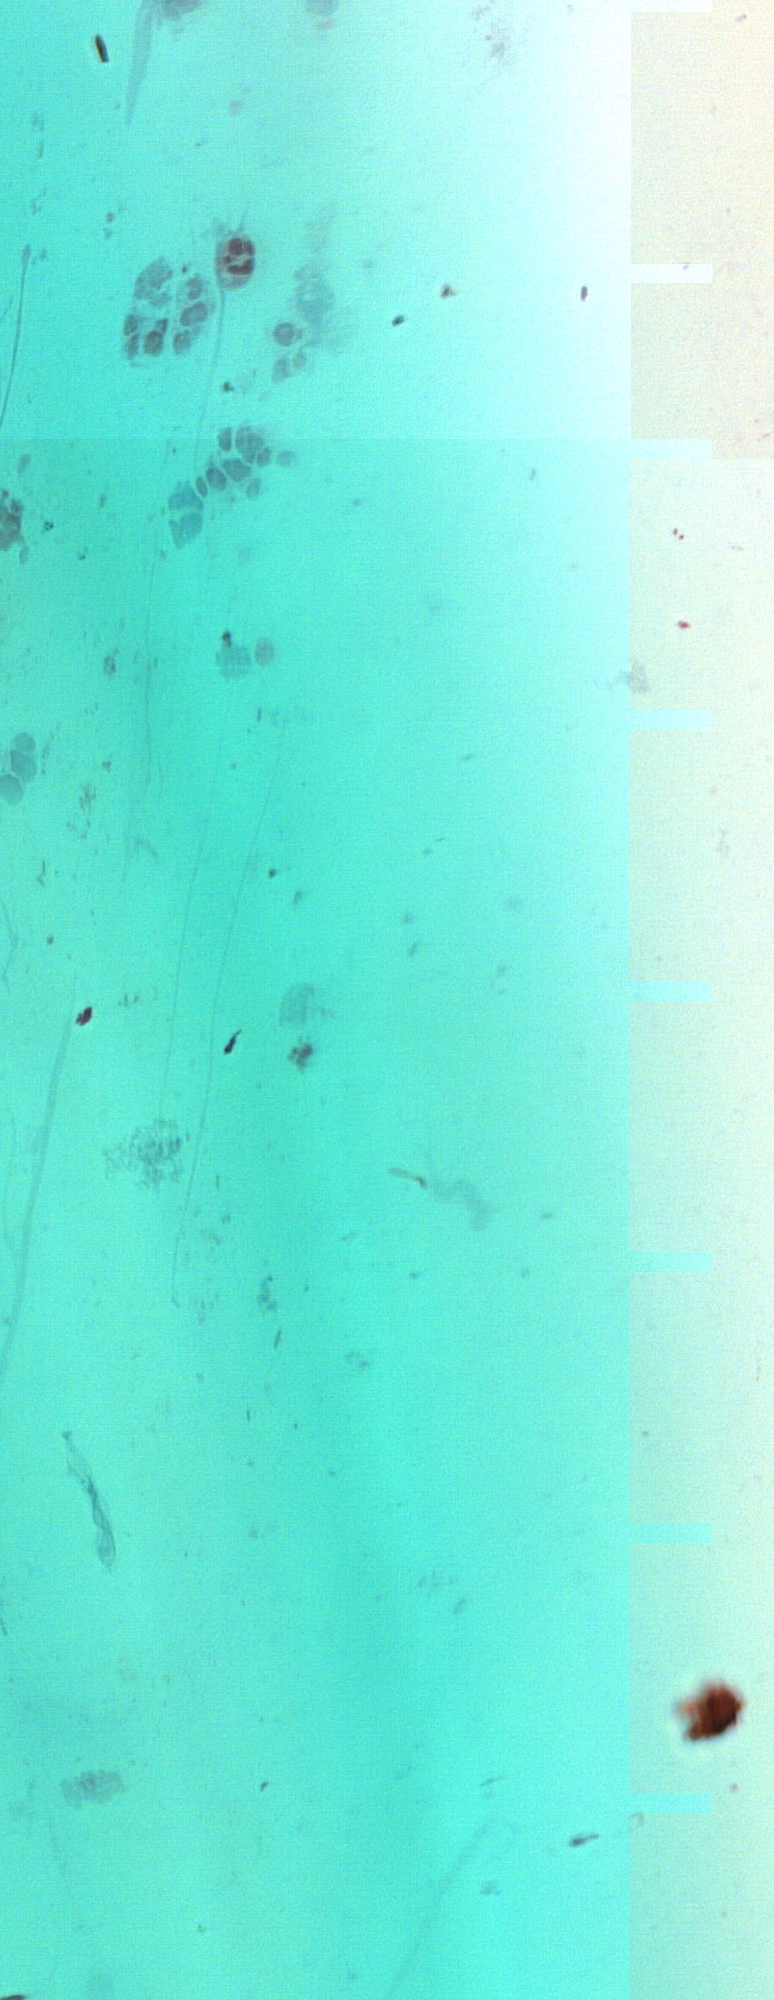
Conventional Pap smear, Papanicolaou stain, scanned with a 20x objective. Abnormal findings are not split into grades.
Read as not interpretable.